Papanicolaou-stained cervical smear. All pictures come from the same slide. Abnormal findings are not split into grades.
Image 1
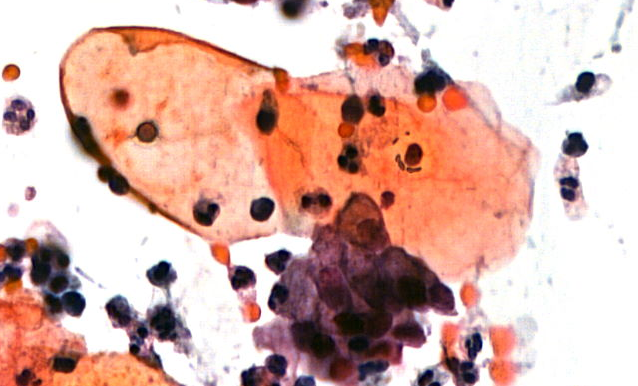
Read as normal cells (NILM).
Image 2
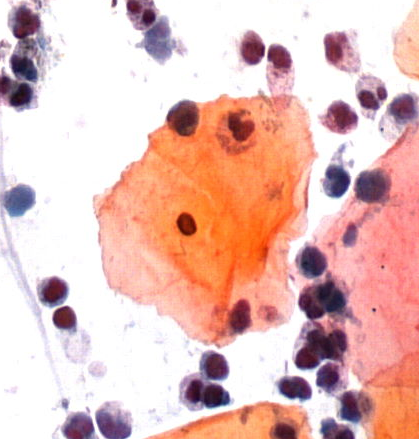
Read as normal cells (NILM).
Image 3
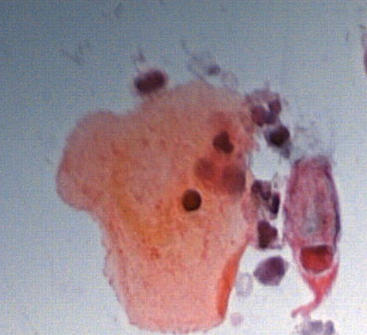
Read as normal cells (NILM).
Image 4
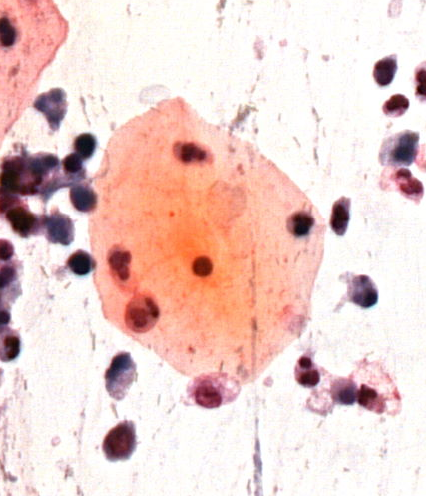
Read as normal cells (NILM).
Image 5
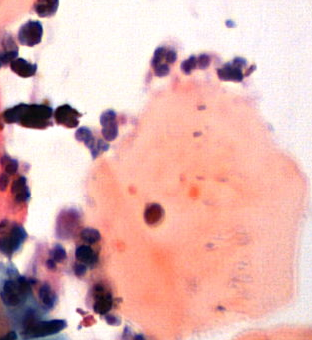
Interpretation: normal cells (NILM).
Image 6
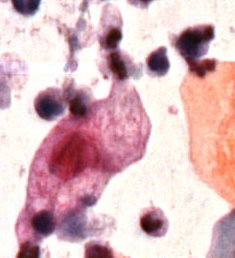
Classified as epithelial cell abnormality.